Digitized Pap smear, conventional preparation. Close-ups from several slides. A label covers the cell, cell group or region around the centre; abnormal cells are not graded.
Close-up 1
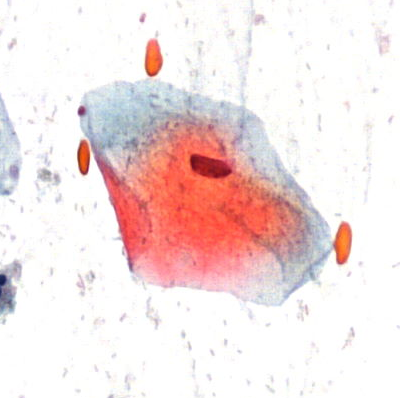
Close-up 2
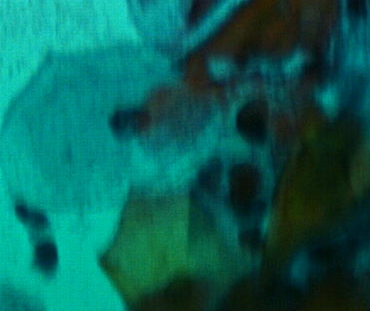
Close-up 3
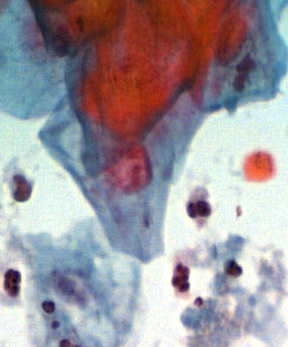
Close-up 1: normal, NILM
Close-up 2: normal, NILM
Close-up 3: epithelial cell abnormality